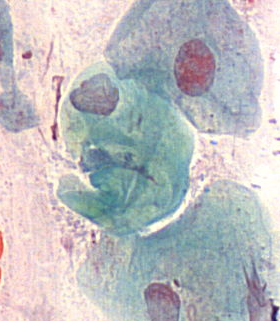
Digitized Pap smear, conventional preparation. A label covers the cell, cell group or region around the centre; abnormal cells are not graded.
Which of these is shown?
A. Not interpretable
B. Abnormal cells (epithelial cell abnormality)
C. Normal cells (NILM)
B. Abnormal cells (epithelial cell abnormality)